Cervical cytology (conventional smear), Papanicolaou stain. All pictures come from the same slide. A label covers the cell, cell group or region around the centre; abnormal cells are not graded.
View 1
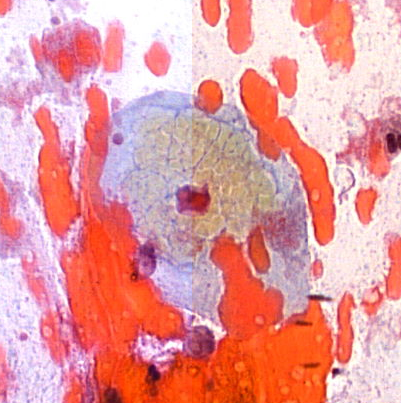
Normal cells (NILM).
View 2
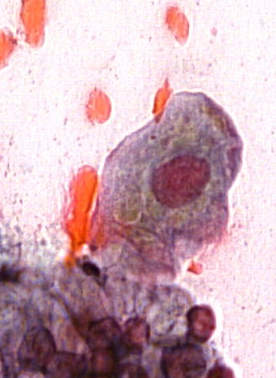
Abnormal cells (epithelial cell abnormality).
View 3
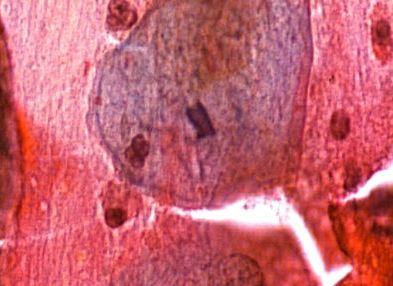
Classified as normal cells (NILM).
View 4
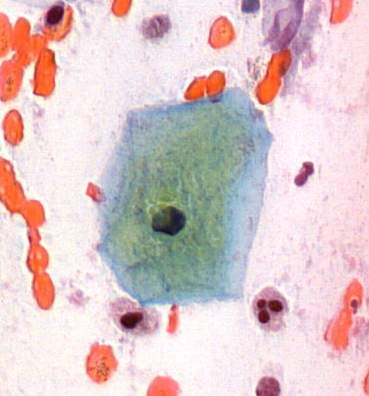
Read as normal cells (NILM).
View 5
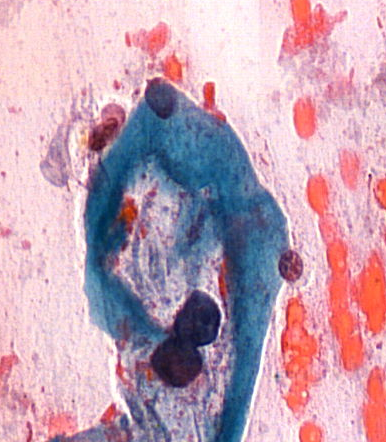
Read as abnormal cells (epithelial cell abnormality).
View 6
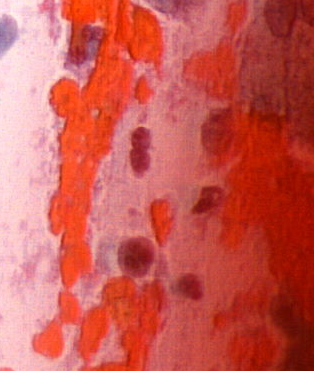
Seen here: not interpretable.